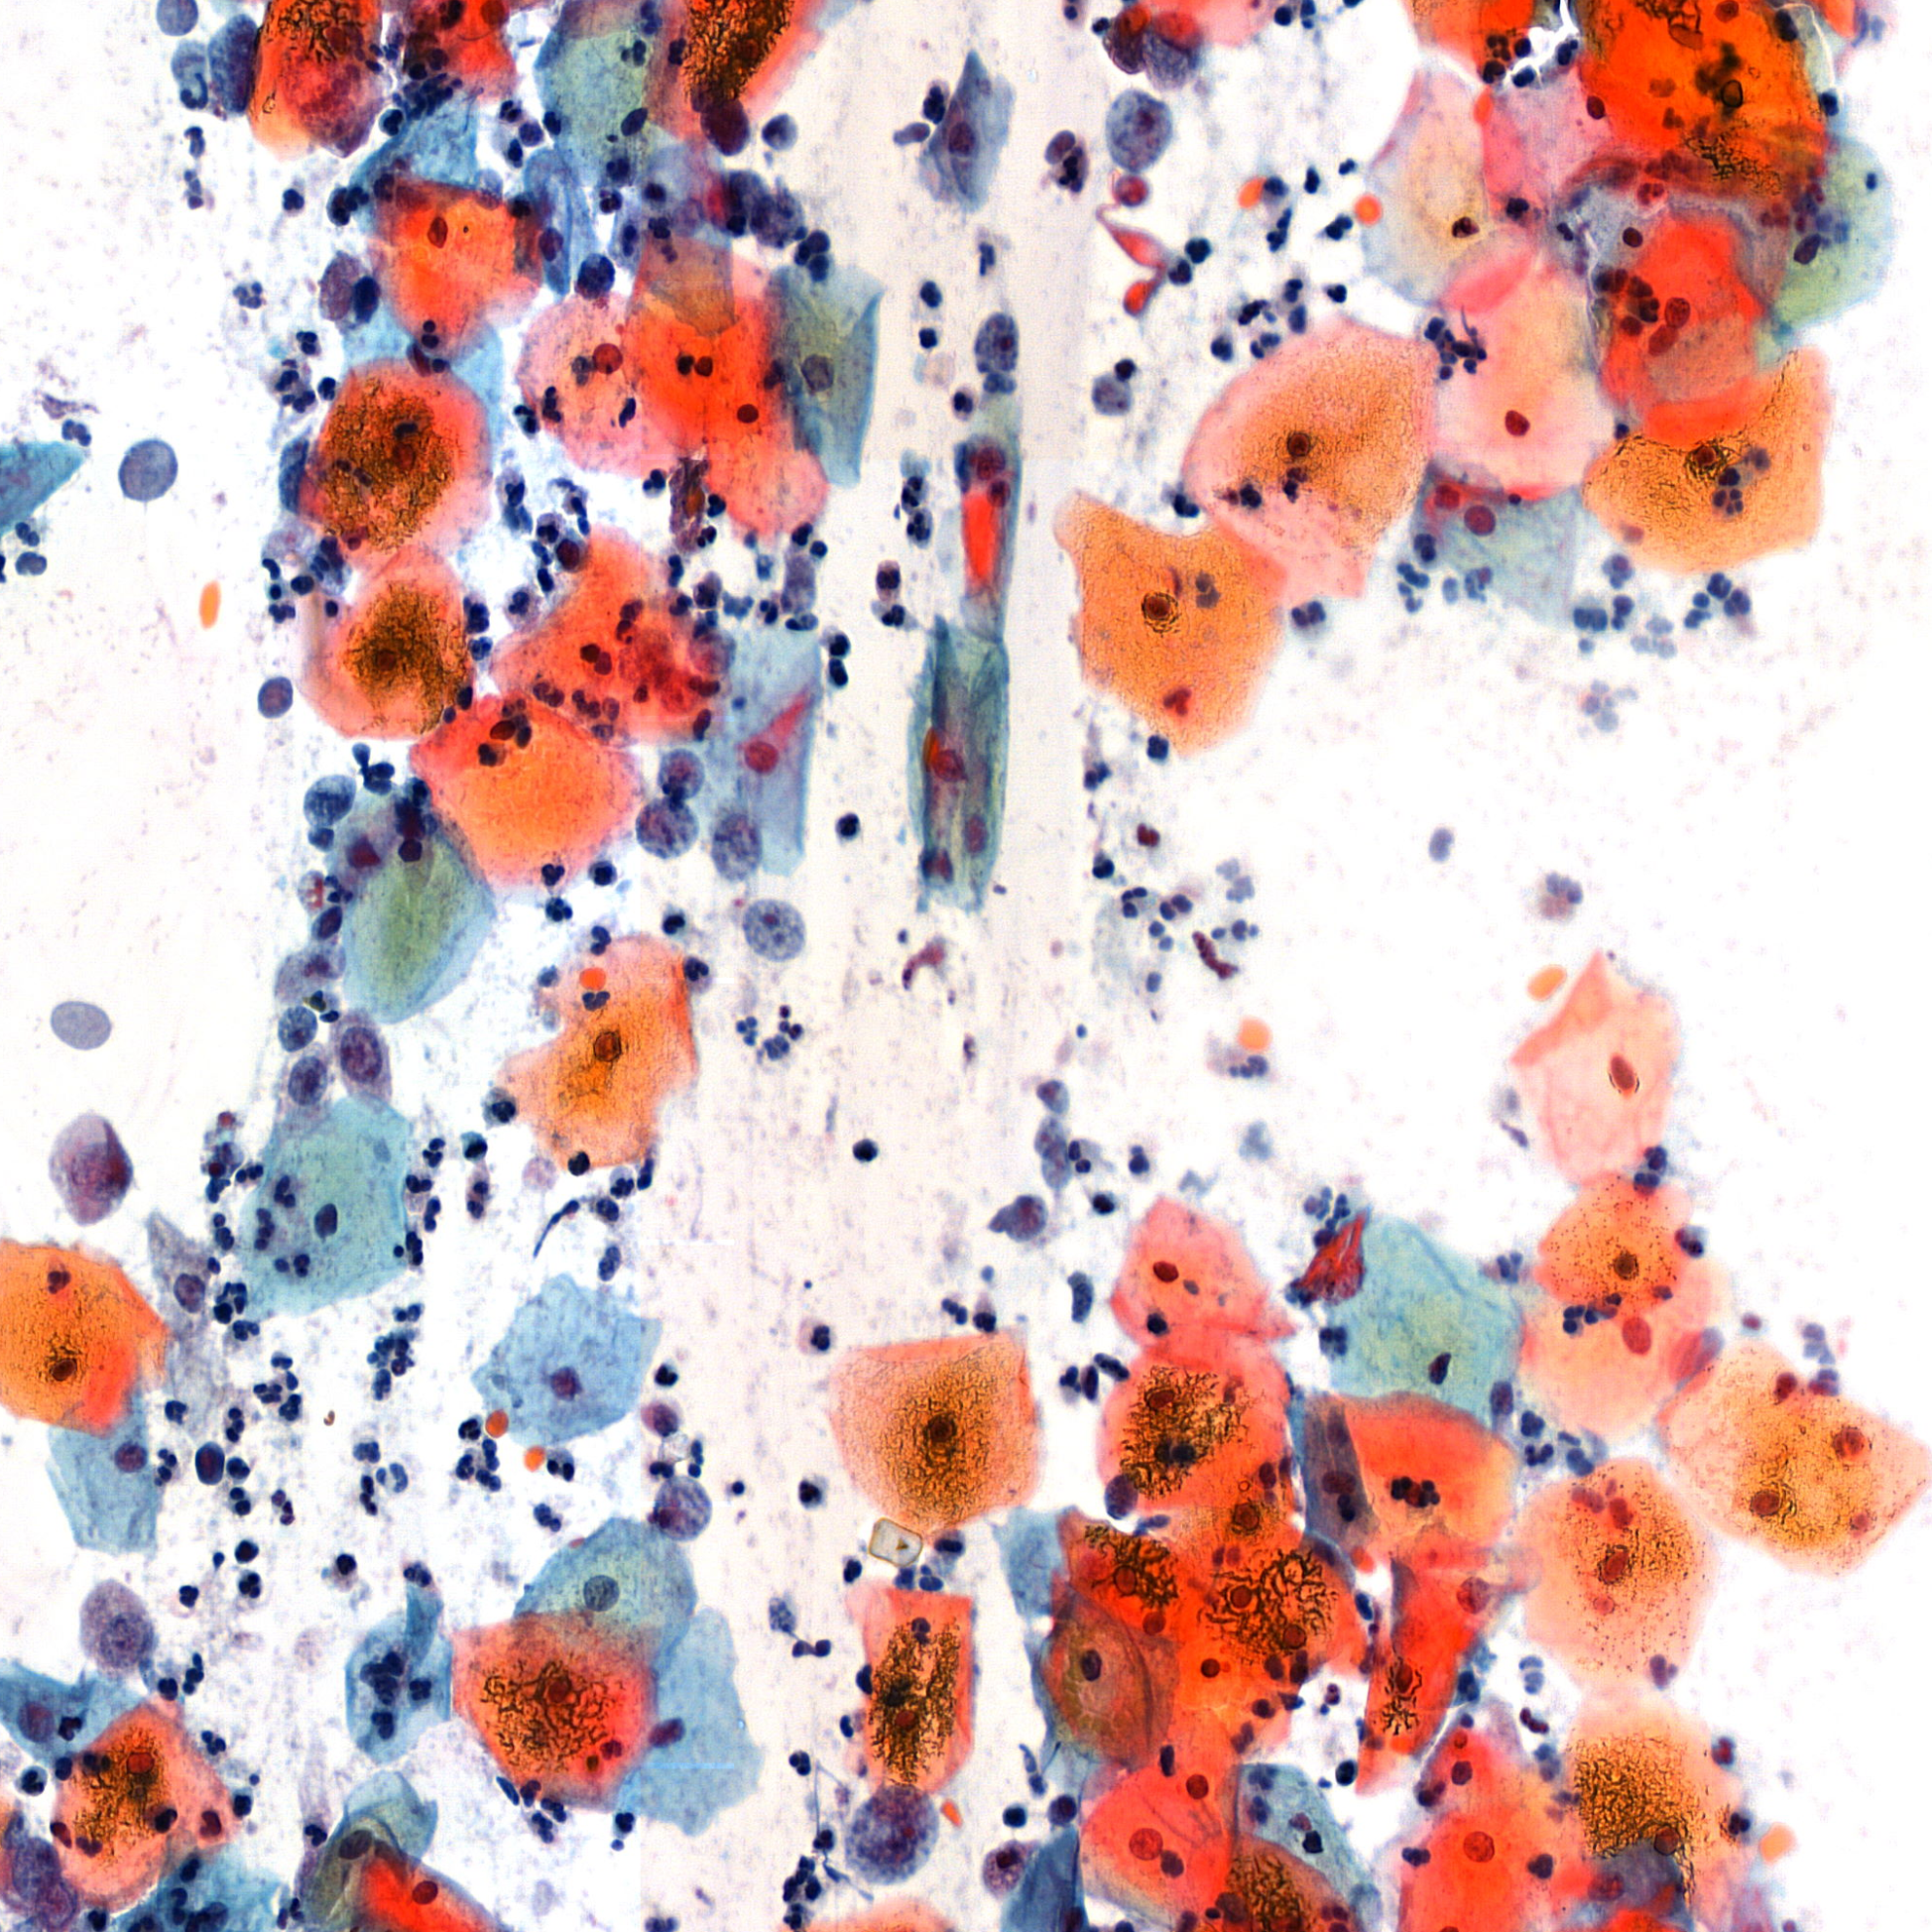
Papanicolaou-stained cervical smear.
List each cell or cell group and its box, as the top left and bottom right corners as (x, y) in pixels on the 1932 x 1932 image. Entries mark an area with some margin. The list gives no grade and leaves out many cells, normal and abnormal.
Abnormal cells (epithelial cell abnormality): (582, 541), (910, 951)
Negative for intraepithelial lesion or malignancy (NILM): (1634, 53), (1932, 415); (828, 513), (1096, 981)